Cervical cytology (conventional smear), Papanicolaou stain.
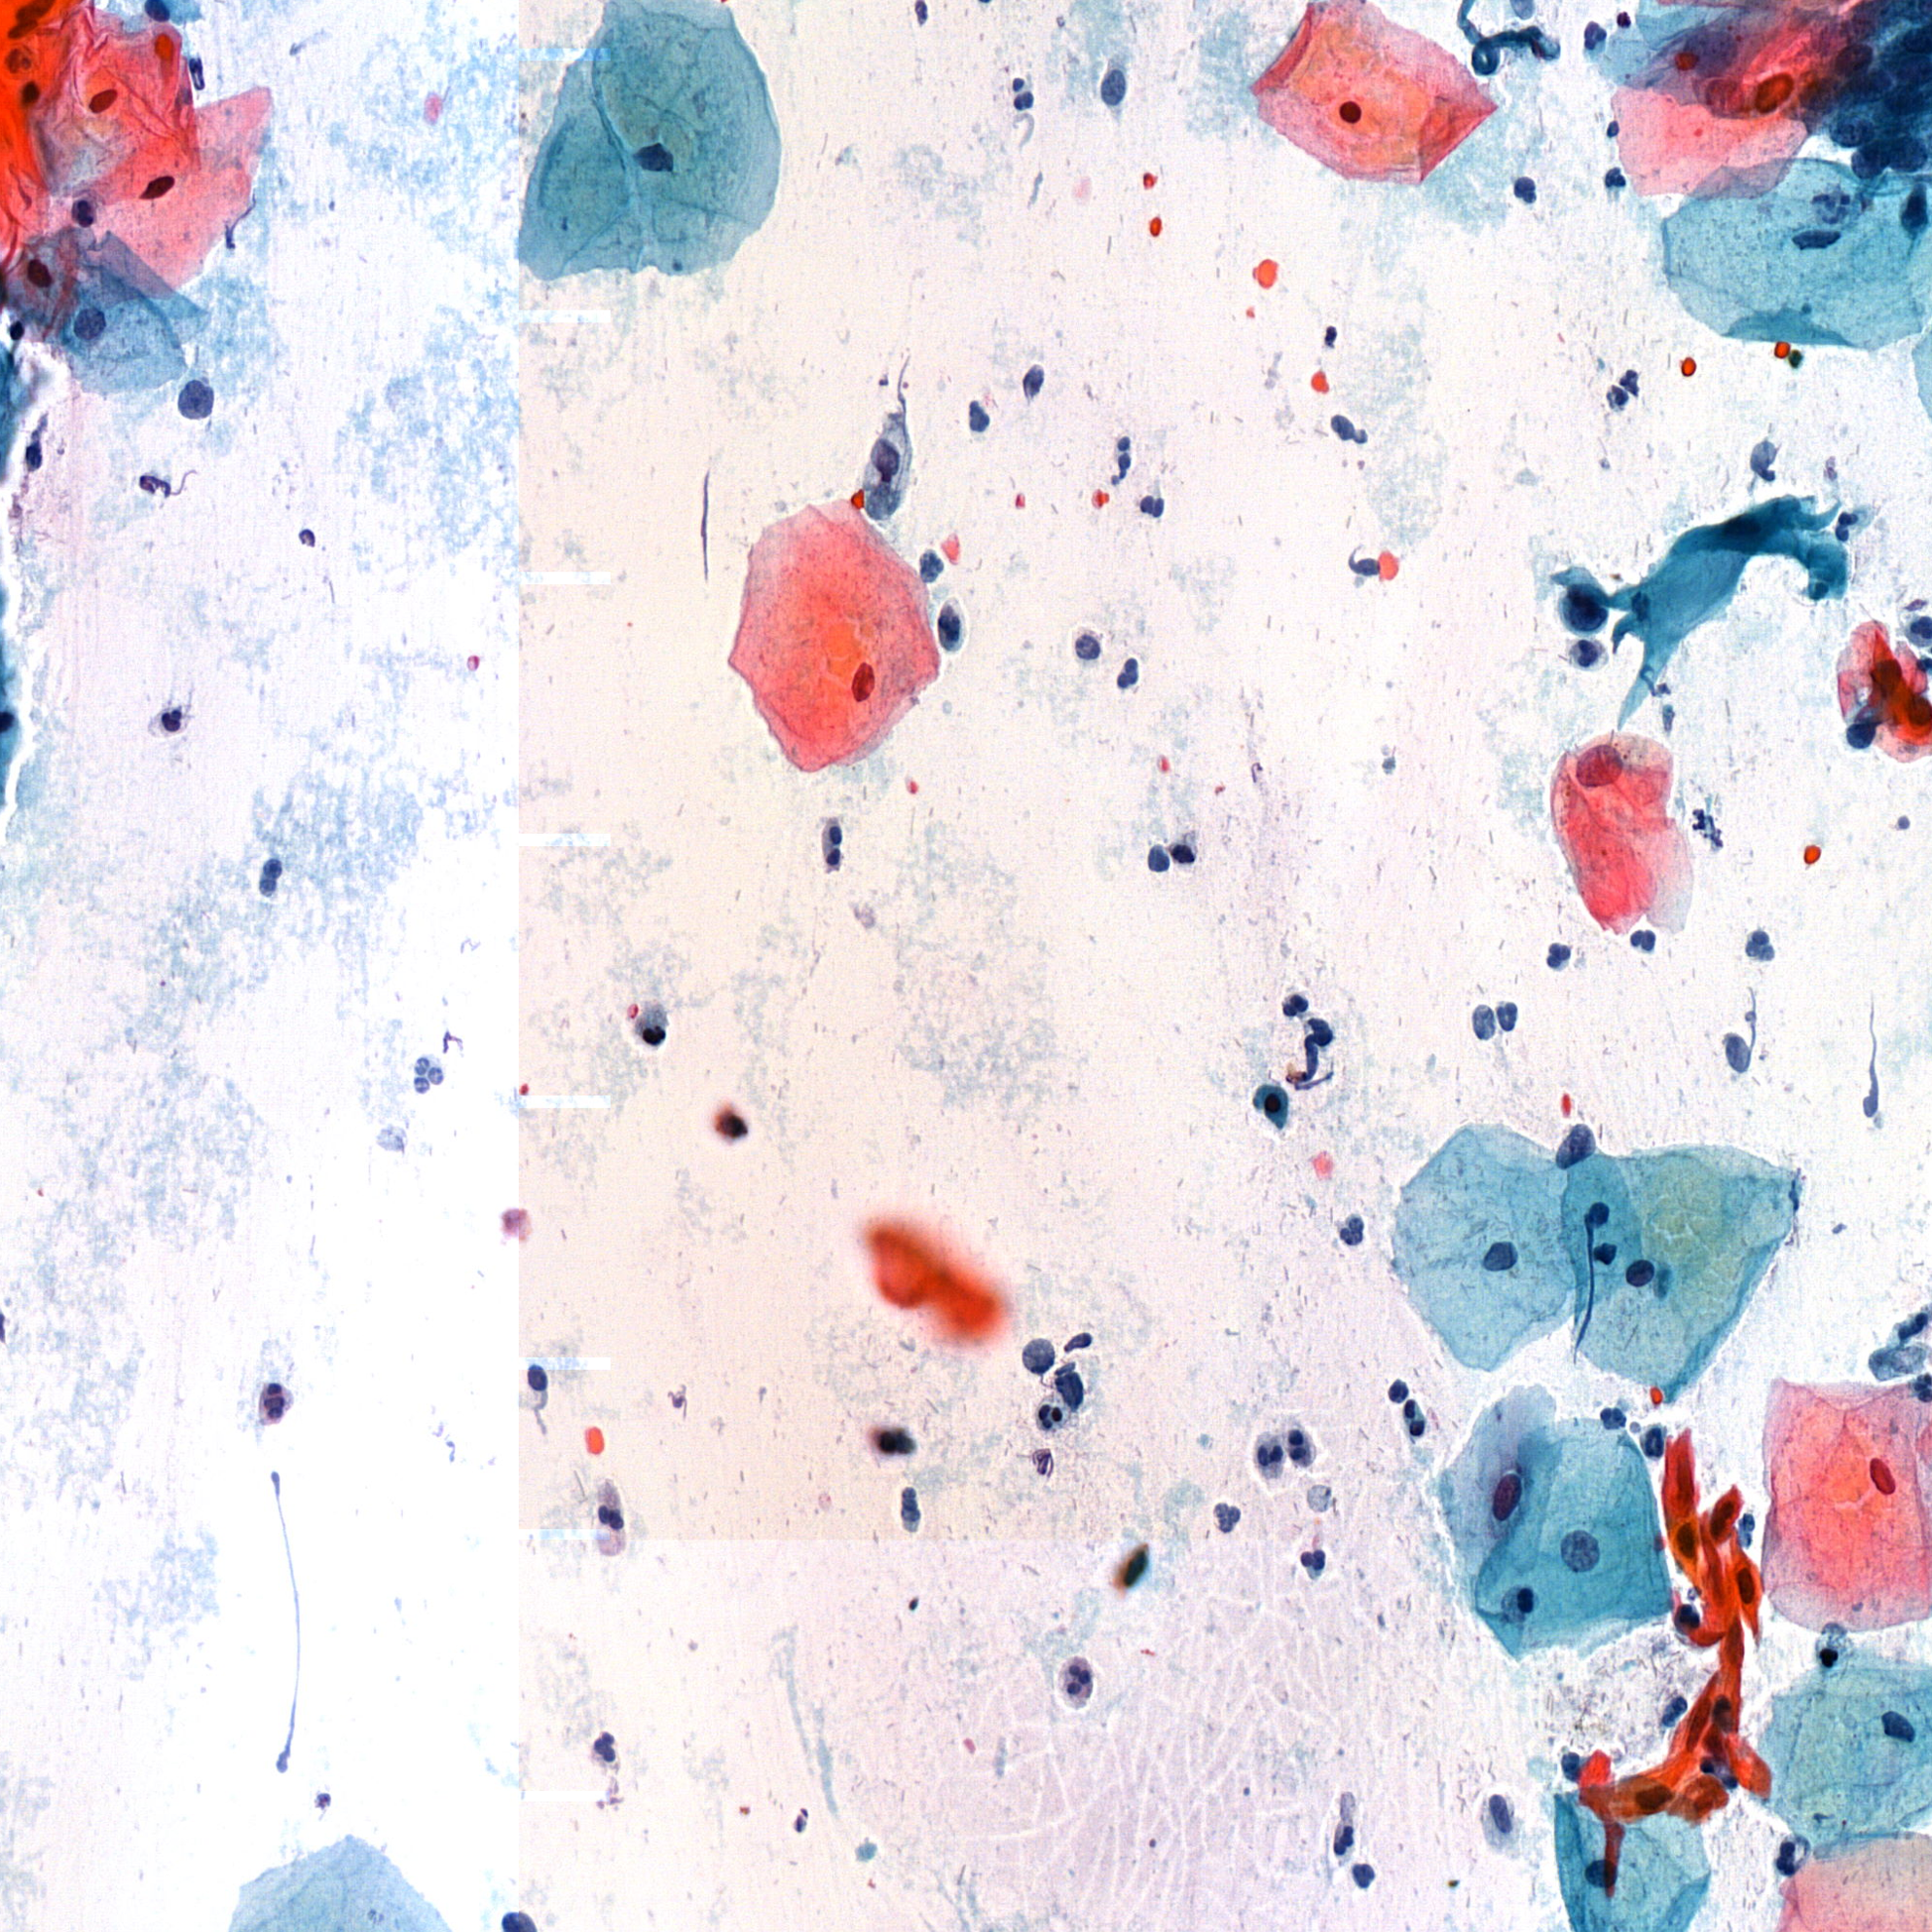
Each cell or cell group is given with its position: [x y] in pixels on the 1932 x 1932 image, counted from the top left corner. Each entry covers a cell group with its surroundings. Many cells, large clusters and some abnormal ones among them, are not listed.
No epithelial abnormality (NILM): [1374 98]; [650 184]; [835 613]; [1597 1260]; [1836 1505]; [1559 1522]; [1832 1744]; [1632 1851]